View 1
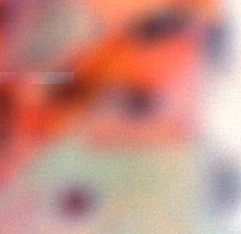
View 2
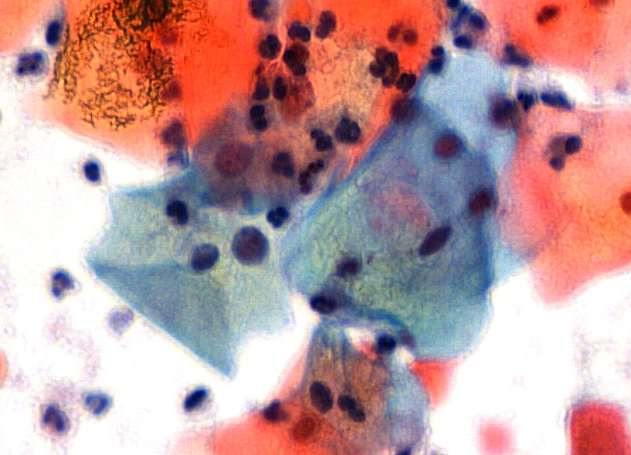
Conventional Pap smear, Papanicolaou stain, scanned with a 20x objective.
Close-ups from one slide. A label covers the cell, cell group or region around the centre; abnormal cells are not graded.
View 1: unsuitable for assessment
View 2: unsuitable for assessment